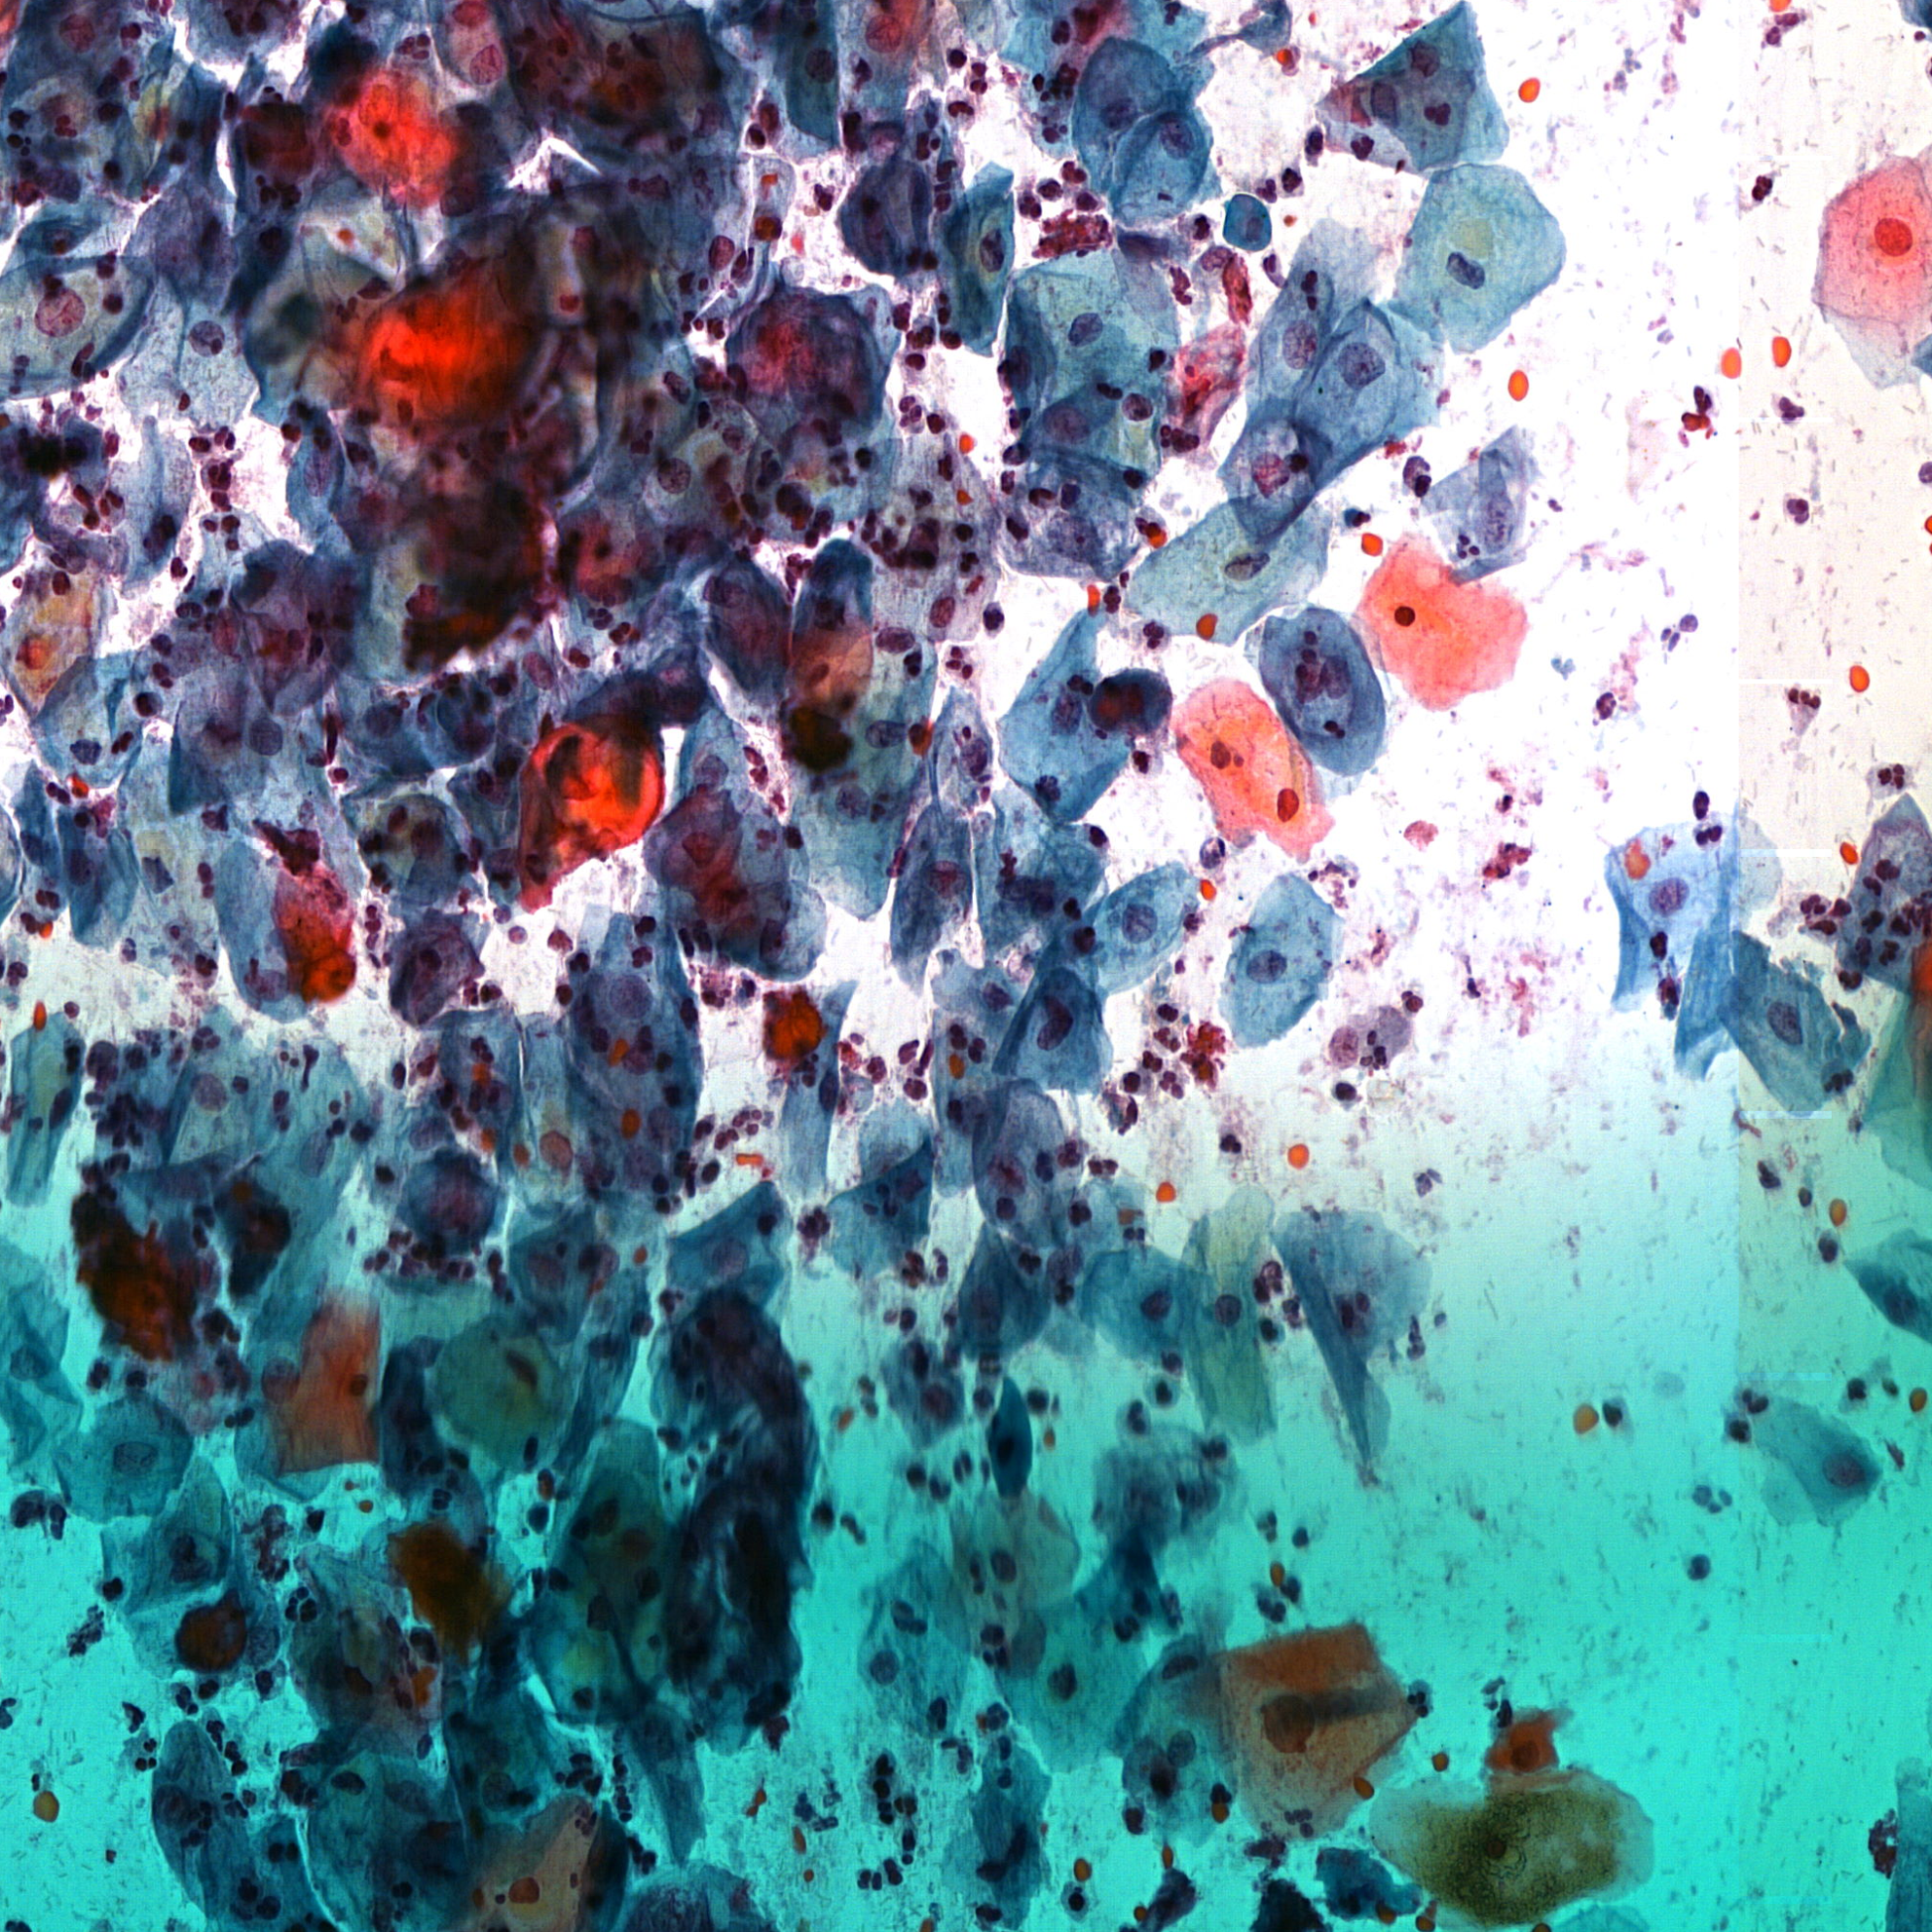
Conventional Pap smear, Papanicolaou stain, scanned with a 20x objective.
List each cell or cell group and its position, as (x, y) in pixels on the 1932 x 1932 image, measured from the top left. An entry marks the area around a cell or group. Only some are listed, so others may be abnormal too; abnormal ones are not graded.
- (1105, 149): abnormal epithelial cells
- (1877, 263): normal cells (NILM)
- (1097, 375): abnormal epithelial cells
- (843, 672): abnormal epithelial cells
- (735, 879): abnormal epithelial cells
- (1281, 959): normal cells (NILM)
- (620, 1071): abnormal epithelial cells
- (1356, 1281): normal cells (NILM)
- (295, 1878): normal cells (NILM)